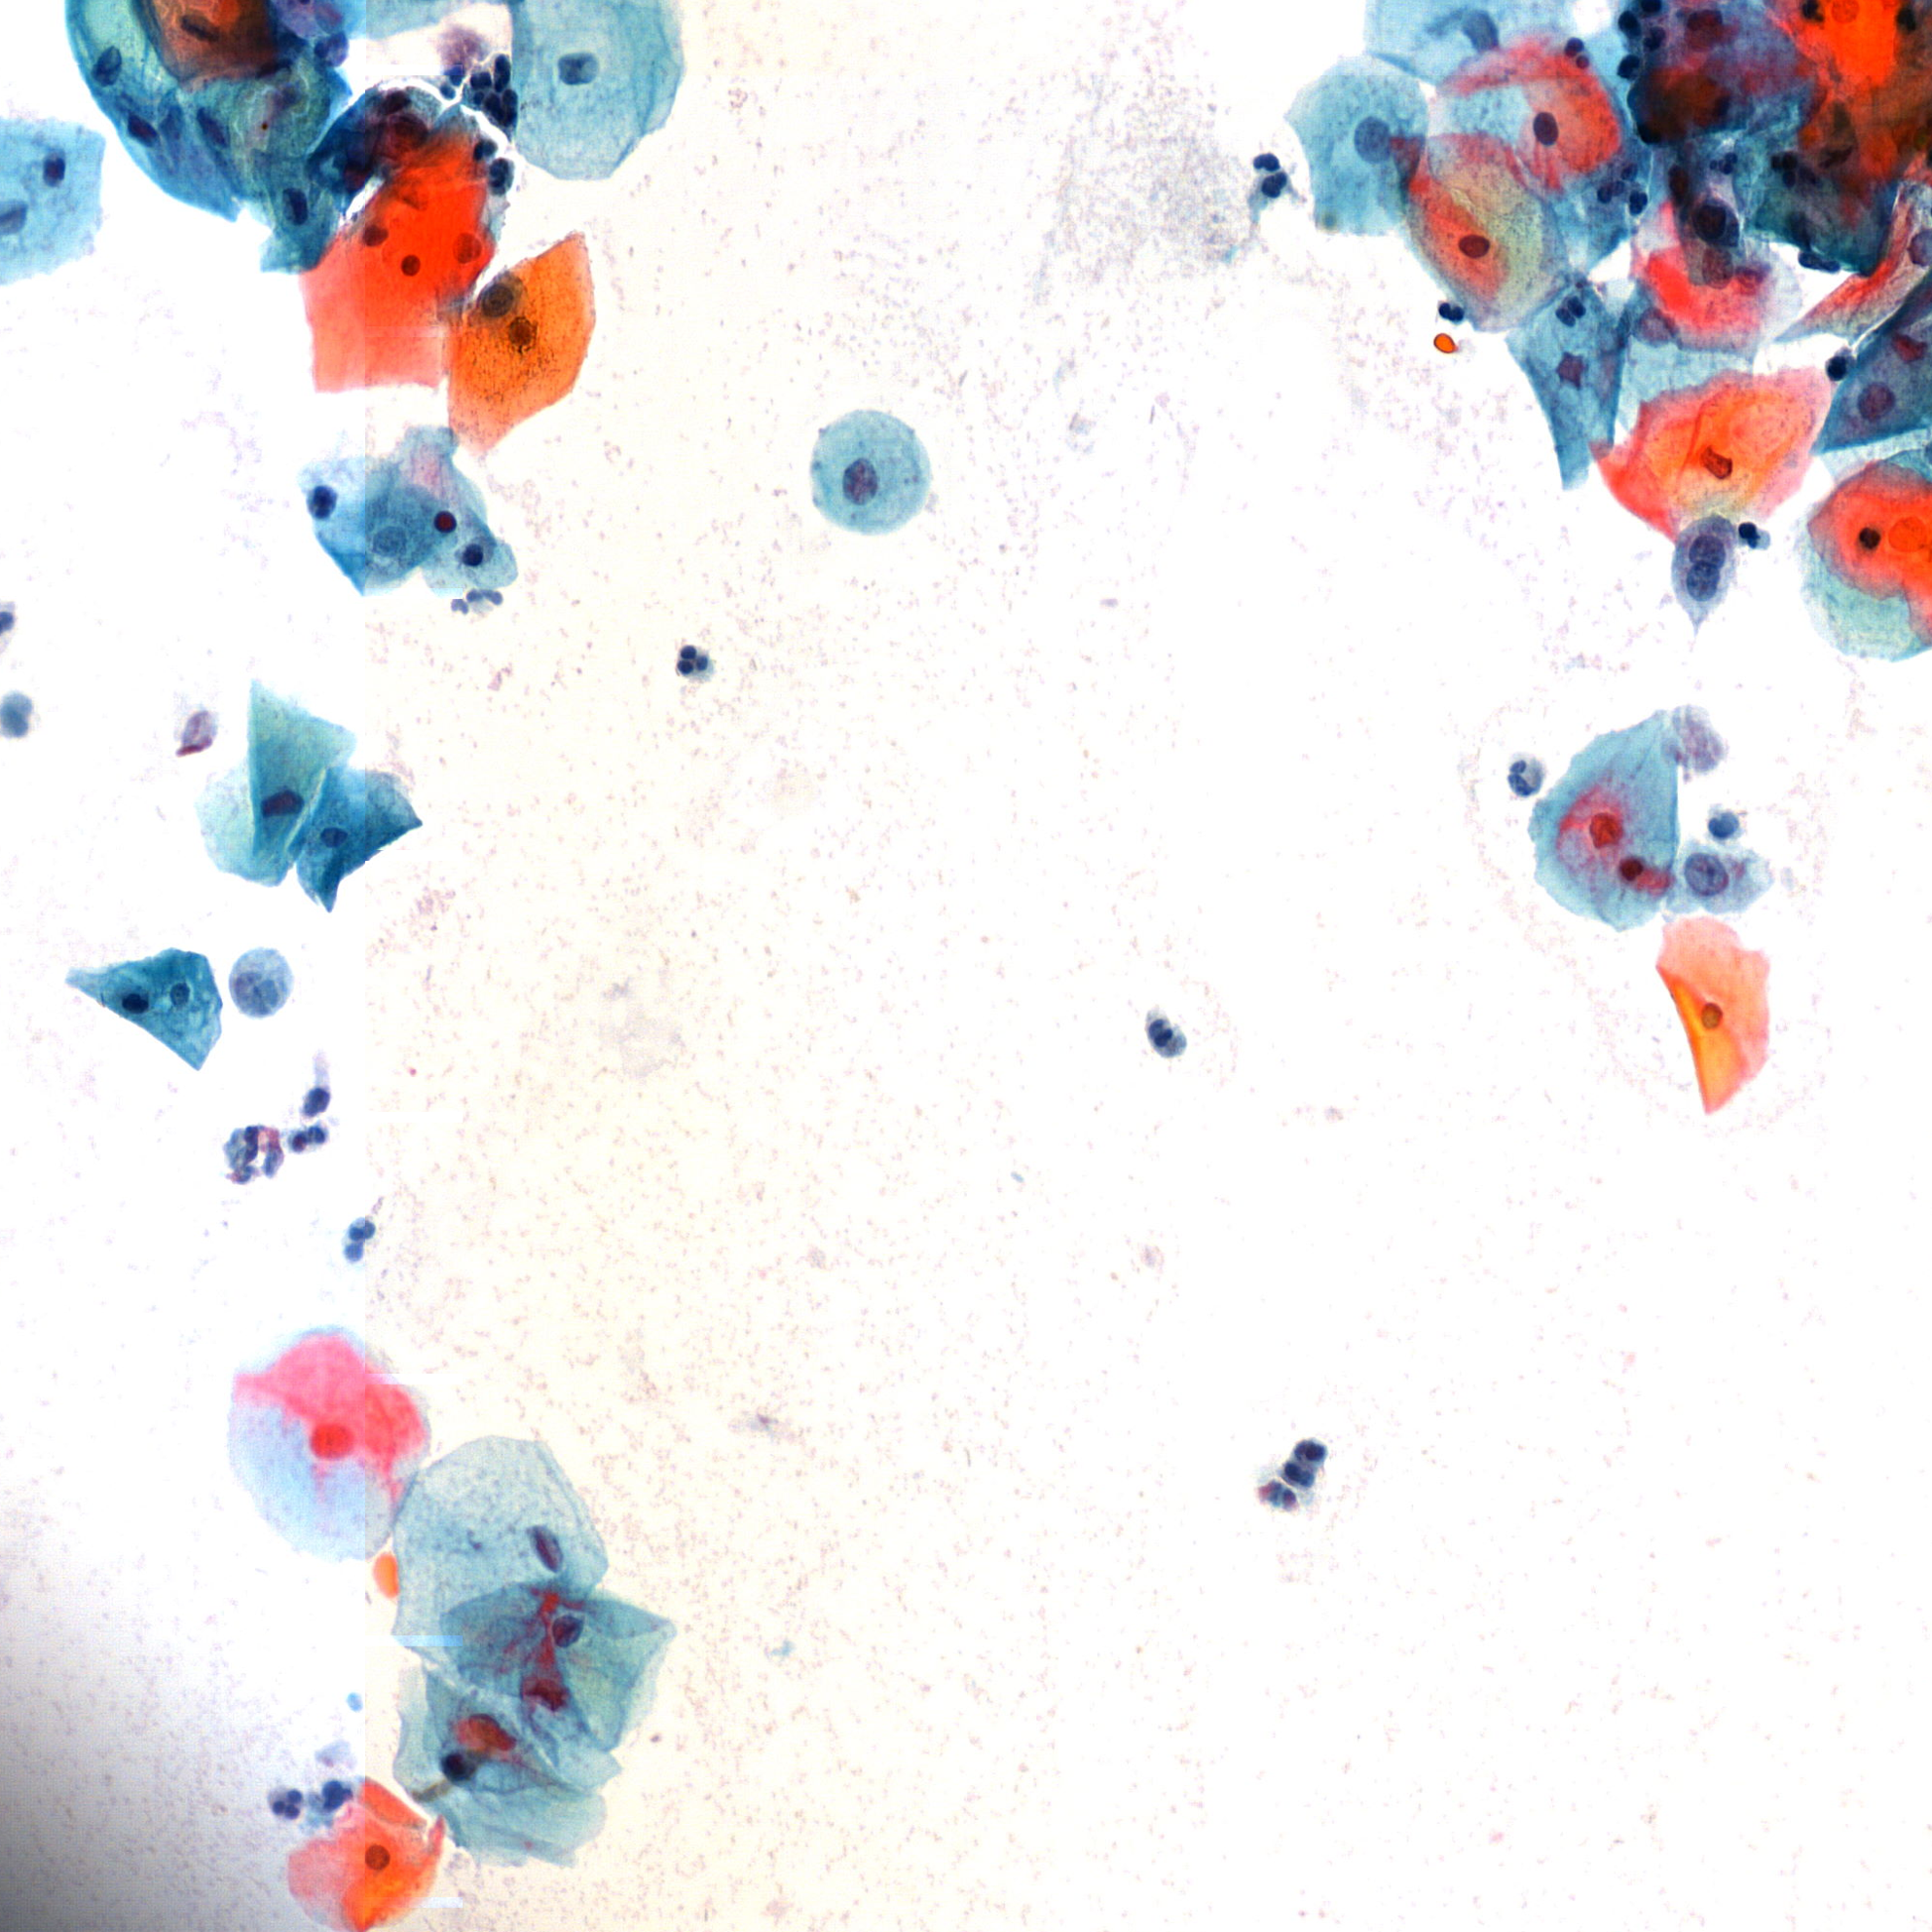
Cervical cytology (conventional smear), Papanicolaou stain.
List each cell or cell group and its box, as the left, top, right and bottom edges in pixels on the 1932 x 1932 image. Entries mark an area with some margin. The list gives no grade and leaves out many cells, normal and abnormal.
Normal cells (NILM) at left=225, top=385, right=607, bottom=702
Normal cells (NILM) at left=3, top=873, right=318, bottom=1148